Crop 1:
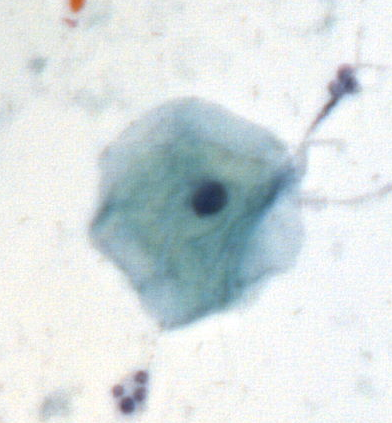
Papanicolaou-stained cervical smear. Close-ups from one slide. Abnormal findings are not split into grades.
{"screening_result": "normal cells (NILM)"}
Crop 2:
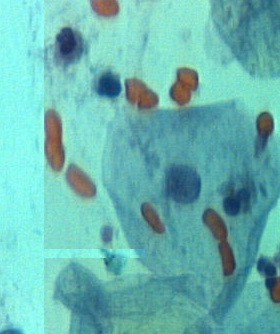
{"screening_result": "normal cells (NILM)"}
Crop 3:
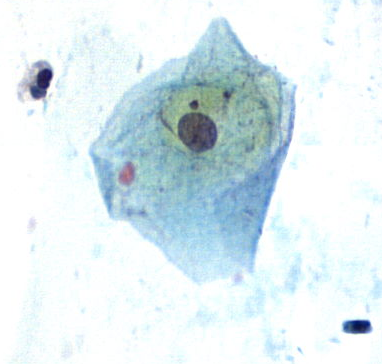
{"screening_result": "normal cells (NILM)"}
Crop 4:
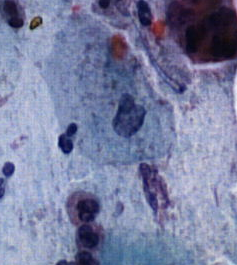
{"screening_result": "abnormal cells (epithelial cell abnormality)"}
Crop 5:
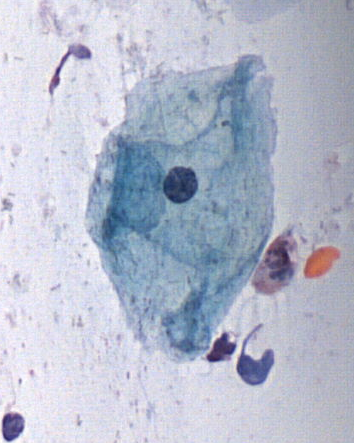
{"screening_result": "normal cells (NILM)"}
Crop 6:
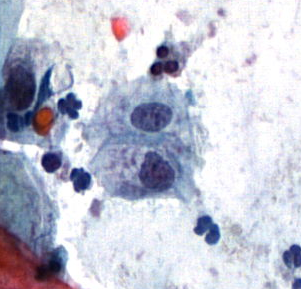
{"screening_result": "abnormal cells (epithelial cell abnormality)"}
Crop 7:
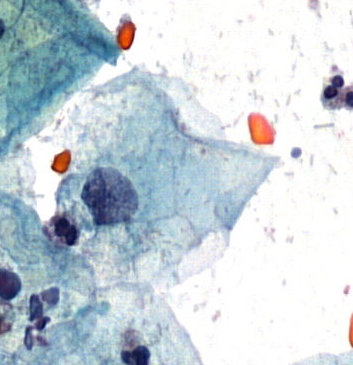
{"screening_result": "abnormal cells (epithelial cell abnormality)"}
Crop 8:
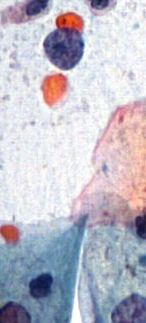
{"screening_result": "normal cells (NILM)"}